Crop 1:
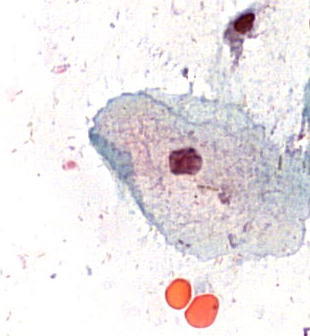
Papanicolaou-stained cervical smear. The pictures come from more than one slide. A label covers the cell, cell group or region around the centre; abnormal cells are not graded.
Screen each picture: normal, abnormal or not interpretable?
Read as no epithelial abnormality (NILM).
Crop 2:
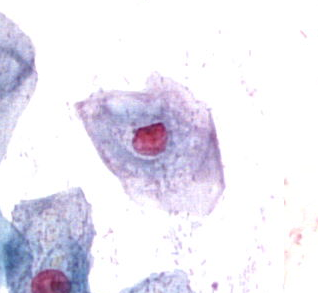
Interpretation: no epithelial abnormality (NILM).
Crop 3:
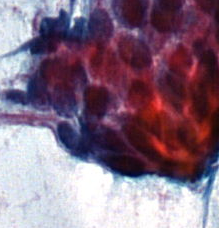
Read as abnormal epithelial cells.
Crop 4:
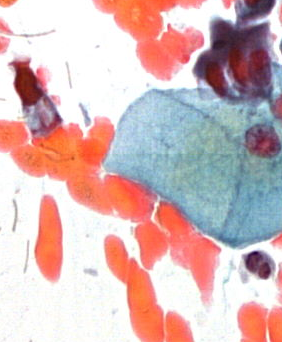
No epithelial abnormality (NILM).
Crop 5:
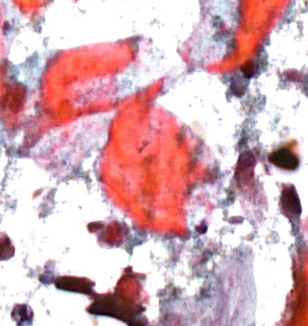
Read as unsuitable for assessment.